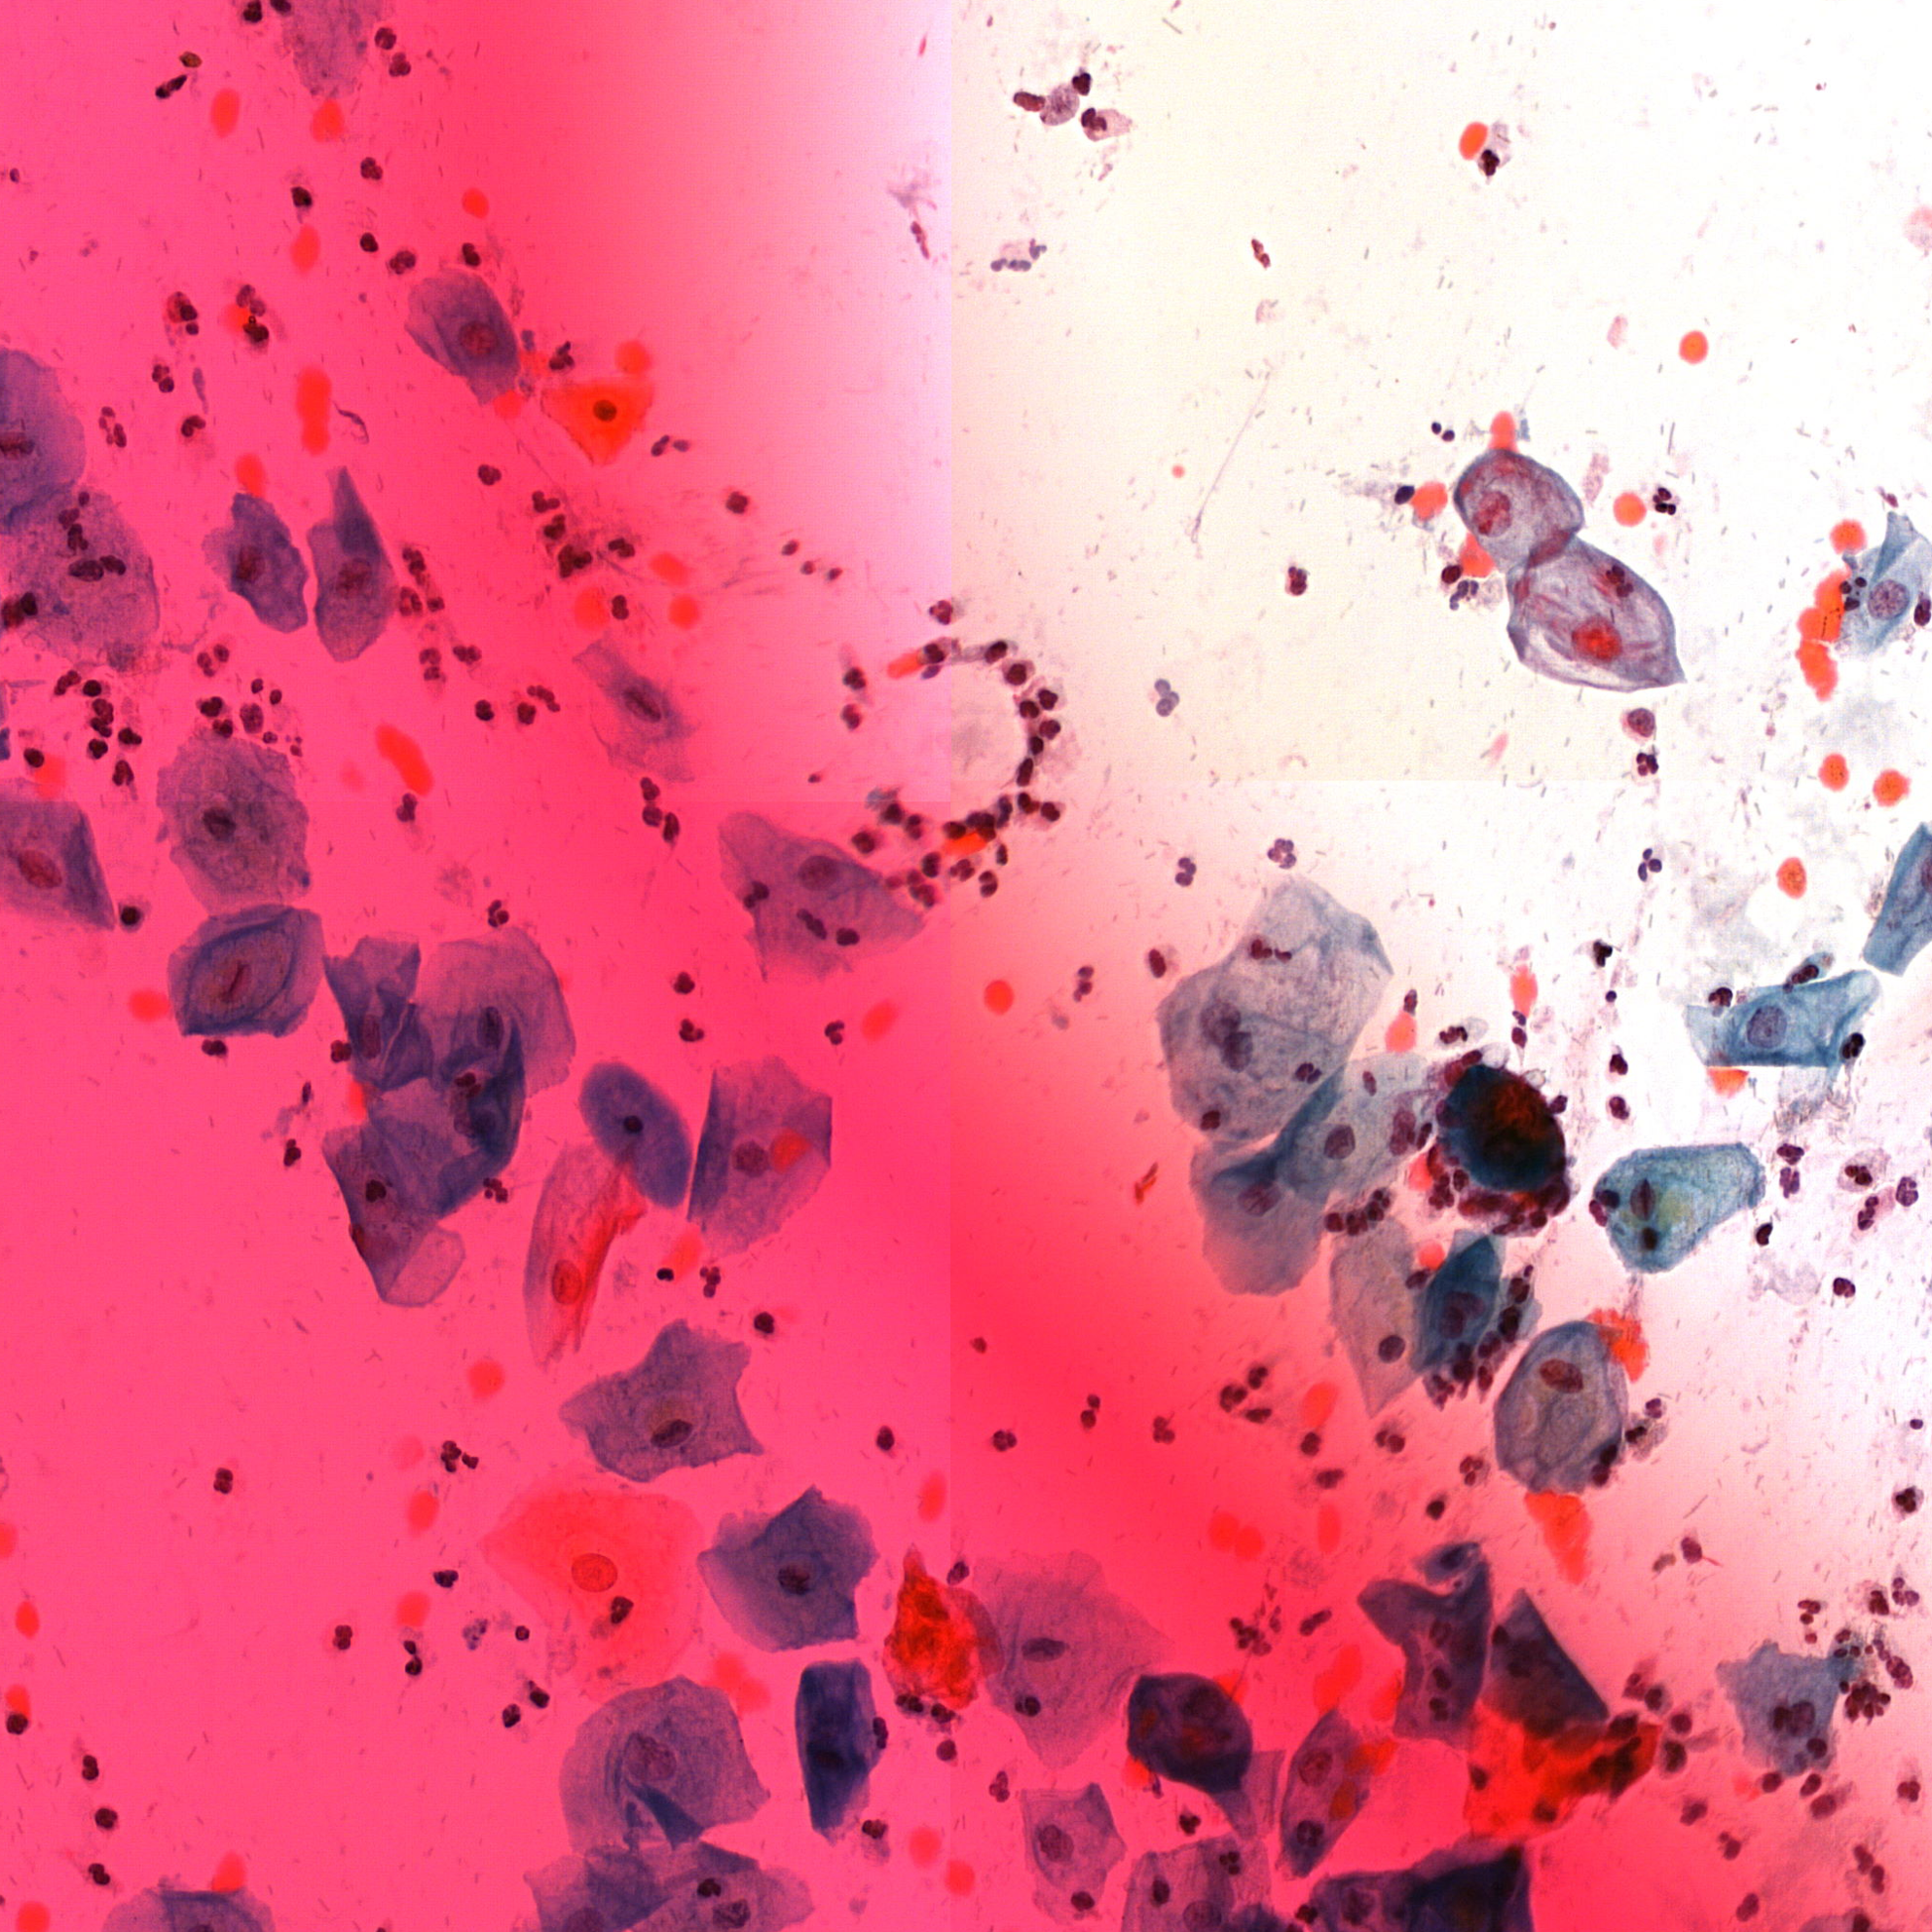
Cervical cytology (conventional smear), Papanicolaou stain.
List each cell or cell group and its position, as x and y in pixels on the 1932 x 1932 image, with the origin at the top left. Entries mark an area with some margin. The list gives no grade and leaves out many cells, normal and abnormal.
- x=1567, y=571: abnormal epithelial cells
- x=1910, y=904: not interpretable
- x=1287, y=1013: normal, NILM
- x=1766, y=1024: normal, NILM
- x=1682, y=1205: normal, NILM